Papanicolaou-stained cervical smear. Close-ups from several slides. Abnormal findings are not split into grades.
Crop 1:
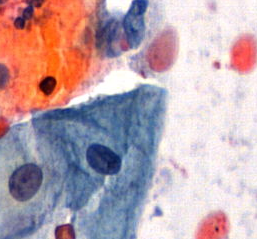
Screening result: negative for intraepithelial lesion or malignancy (NILM)
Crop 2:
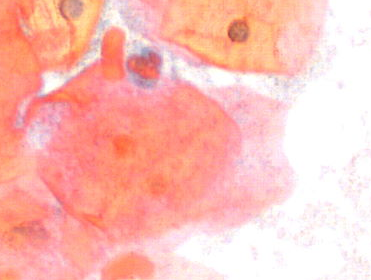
Screening result: not suitable for evaluation